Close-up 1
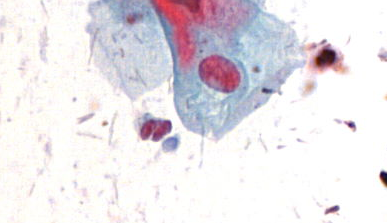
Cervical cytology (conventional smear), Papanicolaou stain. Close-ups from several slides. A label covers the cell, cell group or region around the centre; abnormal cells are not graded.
Seen here: normal, NILM.
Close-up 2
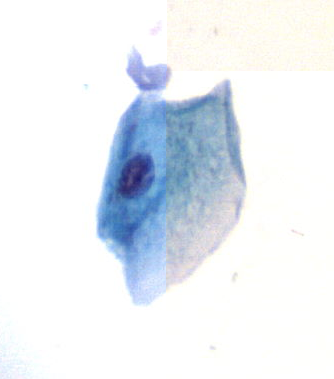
Classified as normal, NILM.
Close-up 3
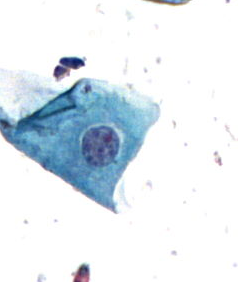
Interpretation: abnormal cells (epithelial cell abnormality).
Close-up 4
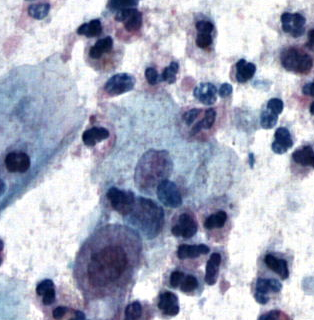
Read as not suitable for evaluation.
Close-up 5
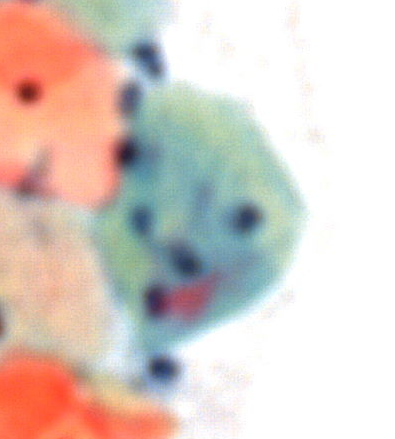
Read as not suitable for evaluation.